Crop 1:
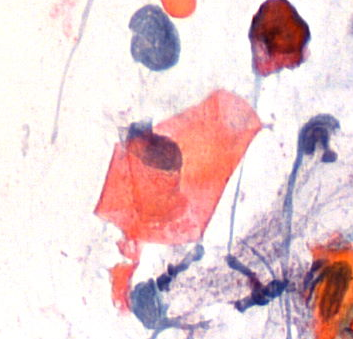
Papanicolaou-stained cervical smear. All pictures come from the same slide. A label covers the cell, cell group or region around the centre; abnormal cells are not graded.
Classified as epithelial cell abnormality.
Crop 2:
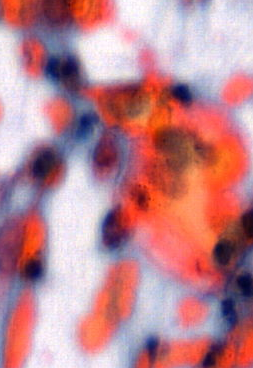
Classified as epithelial cell abnormality.
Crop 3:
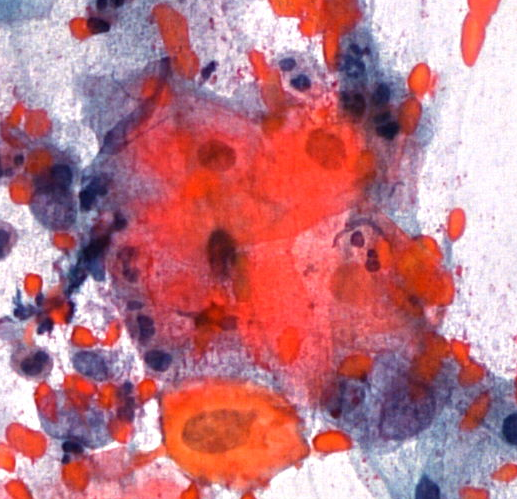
Epithelial cell abnormality.